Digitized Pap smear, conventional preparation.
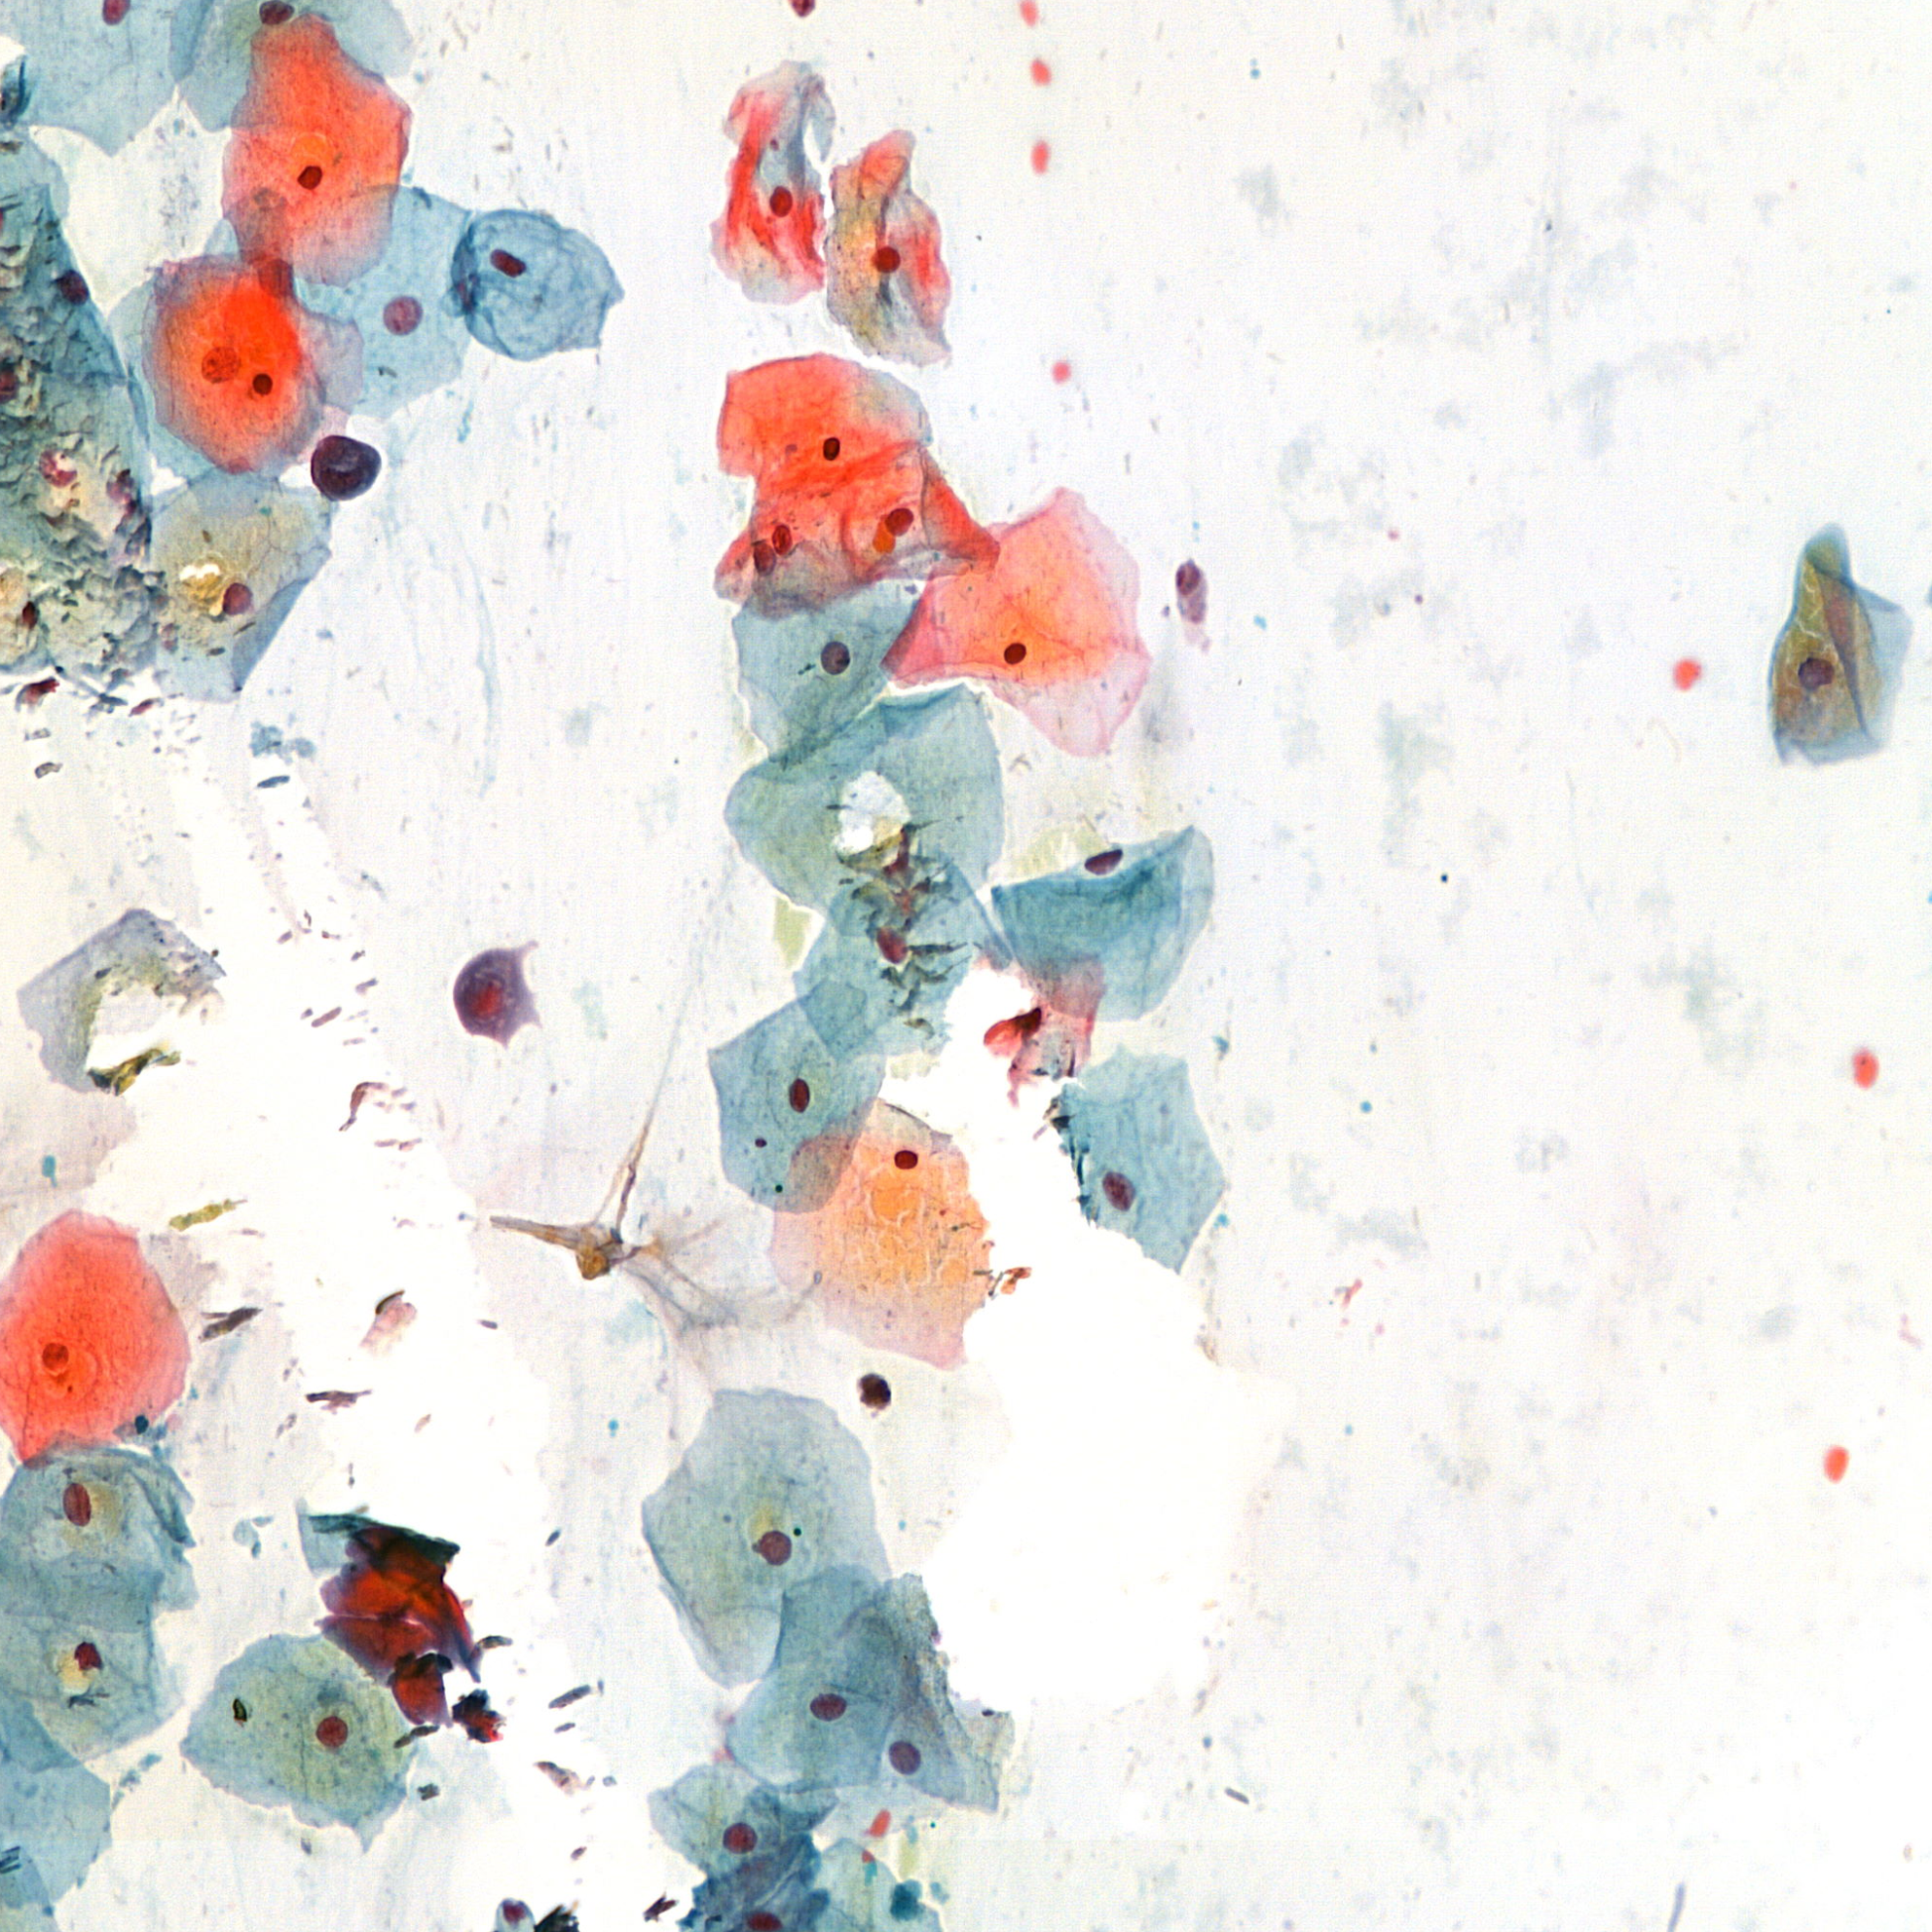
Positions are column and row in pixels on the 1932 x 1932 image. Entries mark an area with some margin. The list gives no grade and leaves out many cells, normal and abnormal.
- column 830, row 464: normal cells (NILM)
- column 1045, row 617: normal cells (NILM)
- column 1851, row 665: normal cells (NILM)
- column 1096, row 932: normal cells (NILM)
- column 1136, row 1160: normal cells (NILM)
- column 112, row 1346: normal cells (NILM)
- column 378, row 1600: normal cells (NILM)
- column 268, row 1722: normal cells (NILM)